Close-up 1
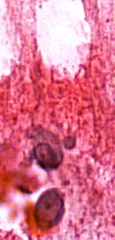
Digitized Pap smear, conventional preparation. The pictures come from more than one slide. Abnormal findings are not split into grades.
Read as not interpretable.
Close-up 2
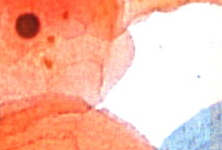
Seen here: negative for intraepithelial lesion or malignancy (NILM).